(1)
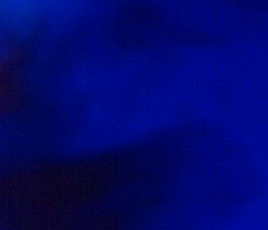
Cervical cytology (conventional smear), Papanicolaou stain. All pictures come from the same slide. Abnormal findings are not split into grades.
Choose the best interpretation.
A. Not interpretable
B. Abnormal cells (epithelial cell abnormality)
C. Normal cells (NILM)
A. Not interpretable
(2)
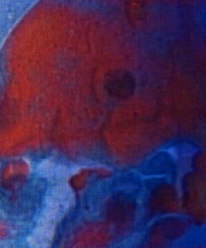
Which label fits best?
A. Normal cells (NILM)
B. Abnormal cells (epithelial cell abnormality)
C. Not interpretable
C. Not interpretable
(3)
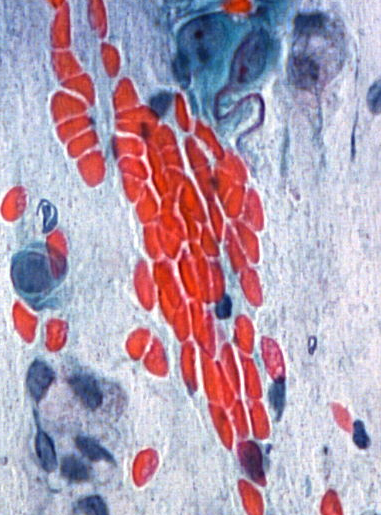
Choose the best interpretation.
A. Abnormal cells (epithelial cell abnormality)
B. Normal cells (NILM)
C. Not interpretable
C. Not interpretable